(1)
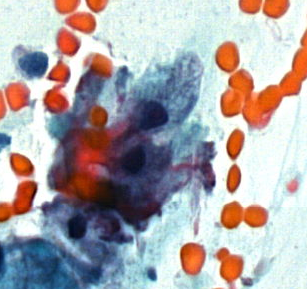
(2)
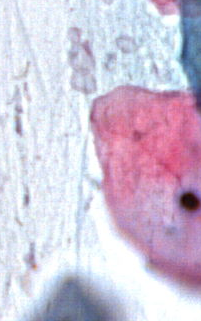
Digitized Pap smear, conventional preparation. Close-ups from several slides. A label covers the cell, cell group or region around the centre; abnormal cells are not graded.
Image 1: no epithelial abnormality (NILM)
Image 2: not suitable for evaluation